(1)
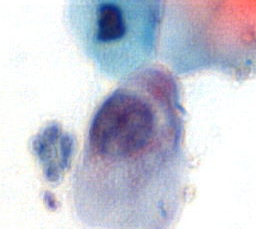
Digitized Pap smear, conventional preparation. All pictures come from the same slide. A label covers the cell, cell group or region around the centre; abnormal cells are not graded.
Screening result: unsuitable for assessment
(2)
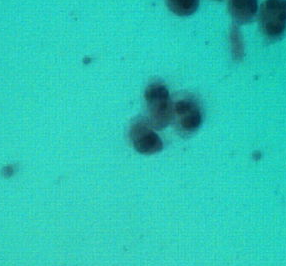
Screening result: unsuitable for assessment
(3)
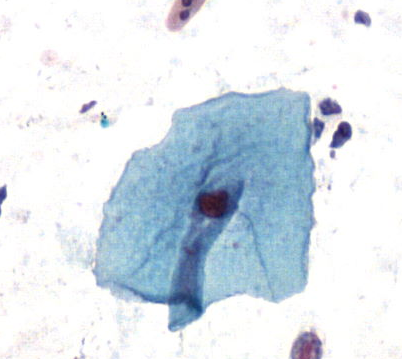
Screening result: normal, NILM
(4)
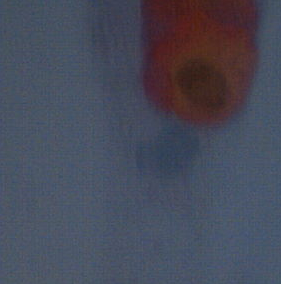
Screening result: unsuitable for assessment